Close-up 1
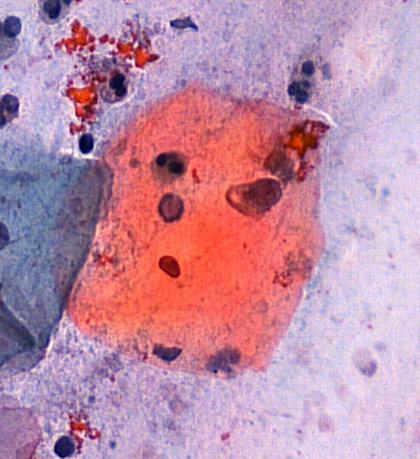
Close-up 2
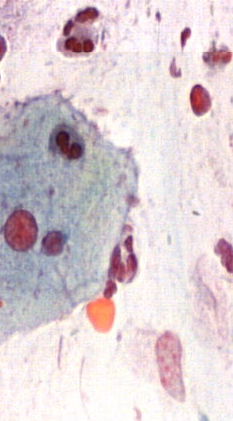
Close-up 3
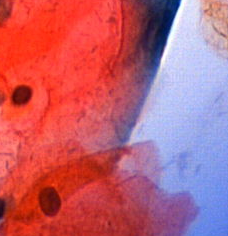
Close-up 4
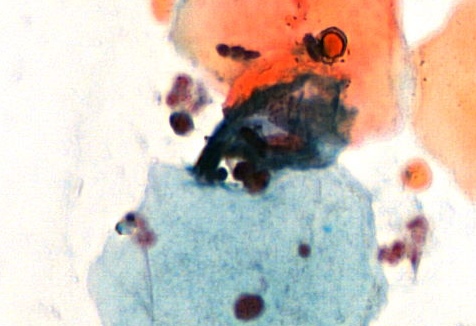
Conventional Pap smear, Papanicolaou stain, scanned with a 20x objective.
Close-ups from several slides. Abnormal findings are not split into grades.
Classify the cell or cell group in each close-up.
Close-up 1: negative for intraepithelial lesion or malignancy (NILM)
Close-up 2: negative for intraepithelial lesion or malignancy (NILM)
Close-up 3: negative for intraepithelial lesion or malignancy (NILM)
Close-up 4: unsuitable for assessment